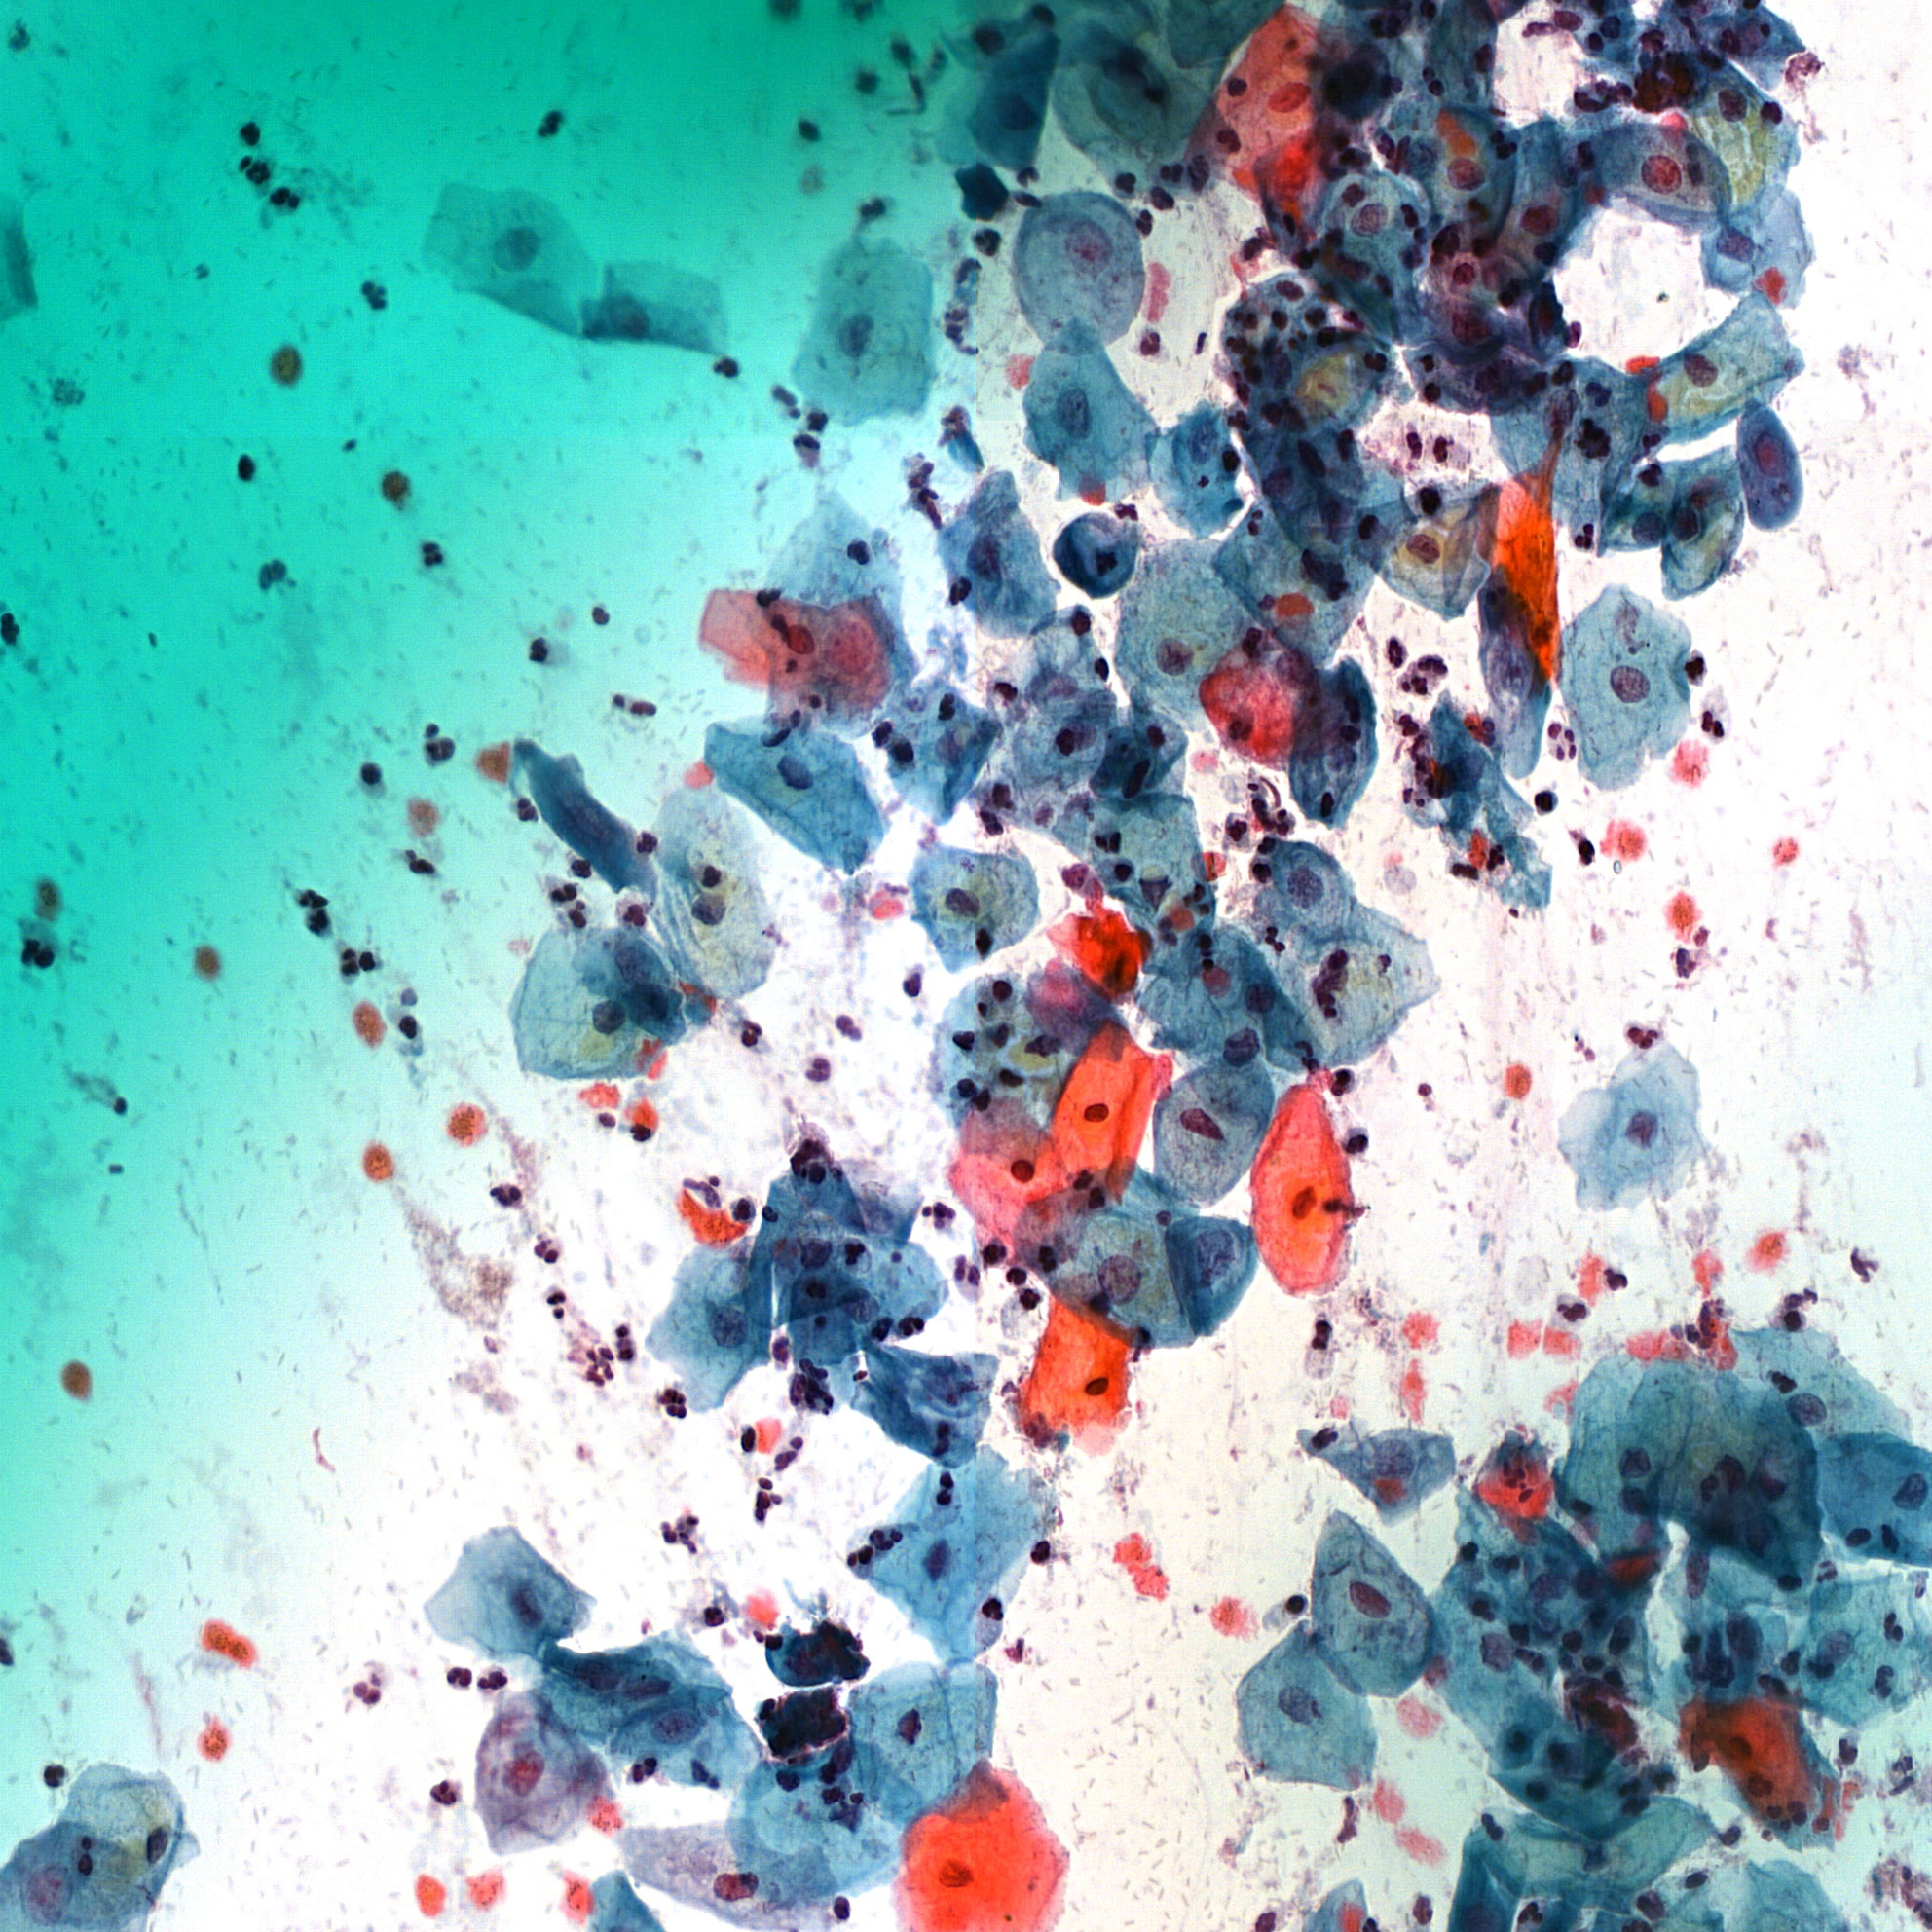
Digitized Pap smear, conventional preparation.
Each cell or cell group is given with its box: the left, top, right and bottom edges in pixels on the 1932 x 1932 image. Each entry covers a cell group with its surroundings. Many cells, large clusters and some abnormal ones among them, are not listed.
No epithelial abnormality (NILM) at left=1341, top=404, right=1590, bottom=669
No epithelial abnormality (NILM) at left=852, top=396, right=1150, bottom=730
Epithelial cell abnormality at left=1236, top=1347, right=1537, bottom=1592